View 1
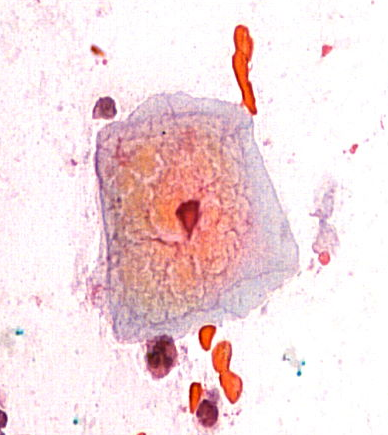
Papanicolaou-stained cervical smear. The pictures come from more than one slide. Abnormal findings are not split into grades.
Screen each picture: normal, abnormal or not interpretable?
Classified as normal cells (NILM).
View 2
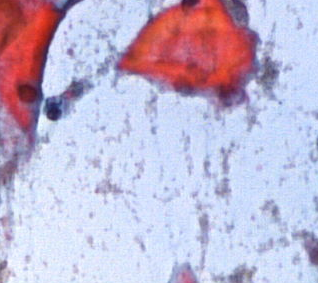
Seen here: not interpretable.
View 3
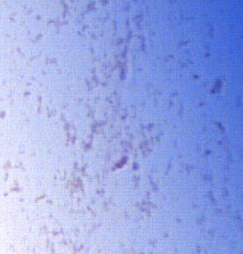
Seen here: not interpretable.
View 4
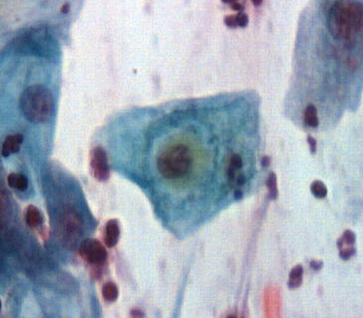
Read as normal cells (NILM).